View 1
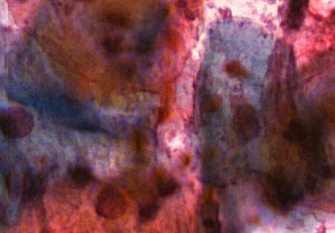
Digitized Pap smear, conventional preparation.
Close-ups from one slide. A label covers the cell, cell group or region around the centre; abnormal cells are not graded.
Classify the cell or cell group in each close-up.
Seen here: negative for intraepithelial lesion or malignancy (NILM).
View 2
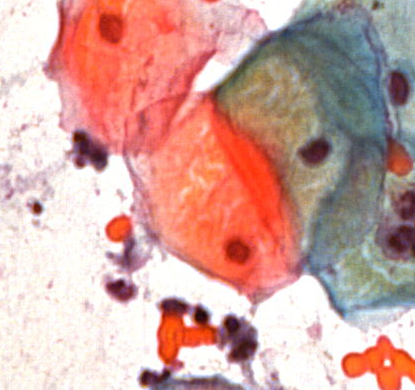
Read as negative for intraepithelial lesion or malignancy (NILM).
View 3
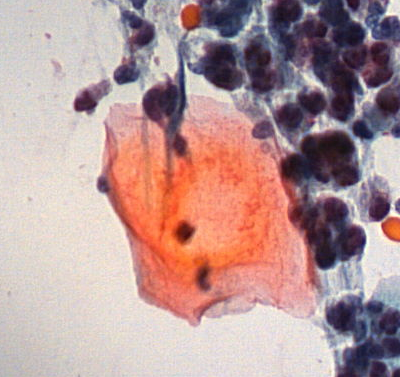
Read as negative for intraepithelial lesion or malignancy (NILM).
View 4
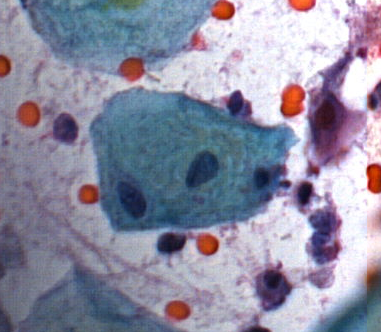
Classified as negative for intraepithelial lesion or malignancy (NILM).
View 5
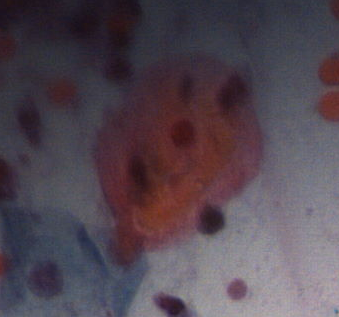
Negative for intraepithelial lesion or malignancy (NILM).